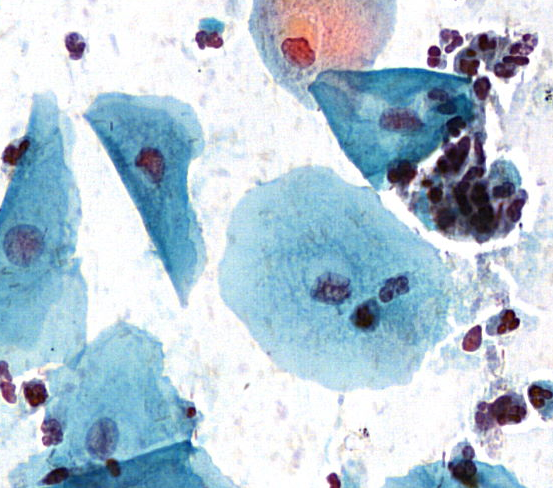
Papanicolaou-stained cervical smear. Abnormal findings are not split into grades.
Interpretation: normal, NILM.